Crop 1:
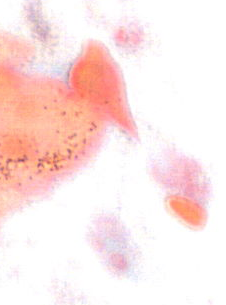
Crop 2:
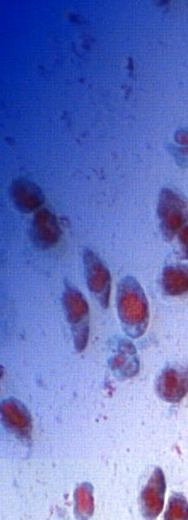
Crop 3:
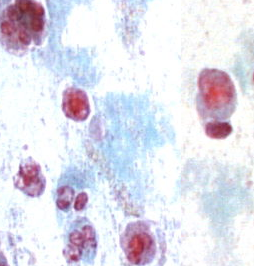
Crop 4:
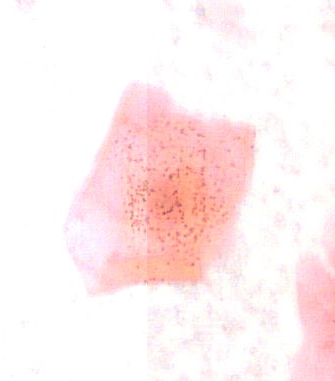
Papanicolaou-stained cervical smear.
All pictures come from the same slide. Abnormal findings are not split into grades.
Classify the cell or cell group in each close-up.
Crop 1: not suitable for evaluation
Crop 2: not suitable for evaluation
Crop 3: not suitable for evaluation
Crop 4: not suitable for evaluation